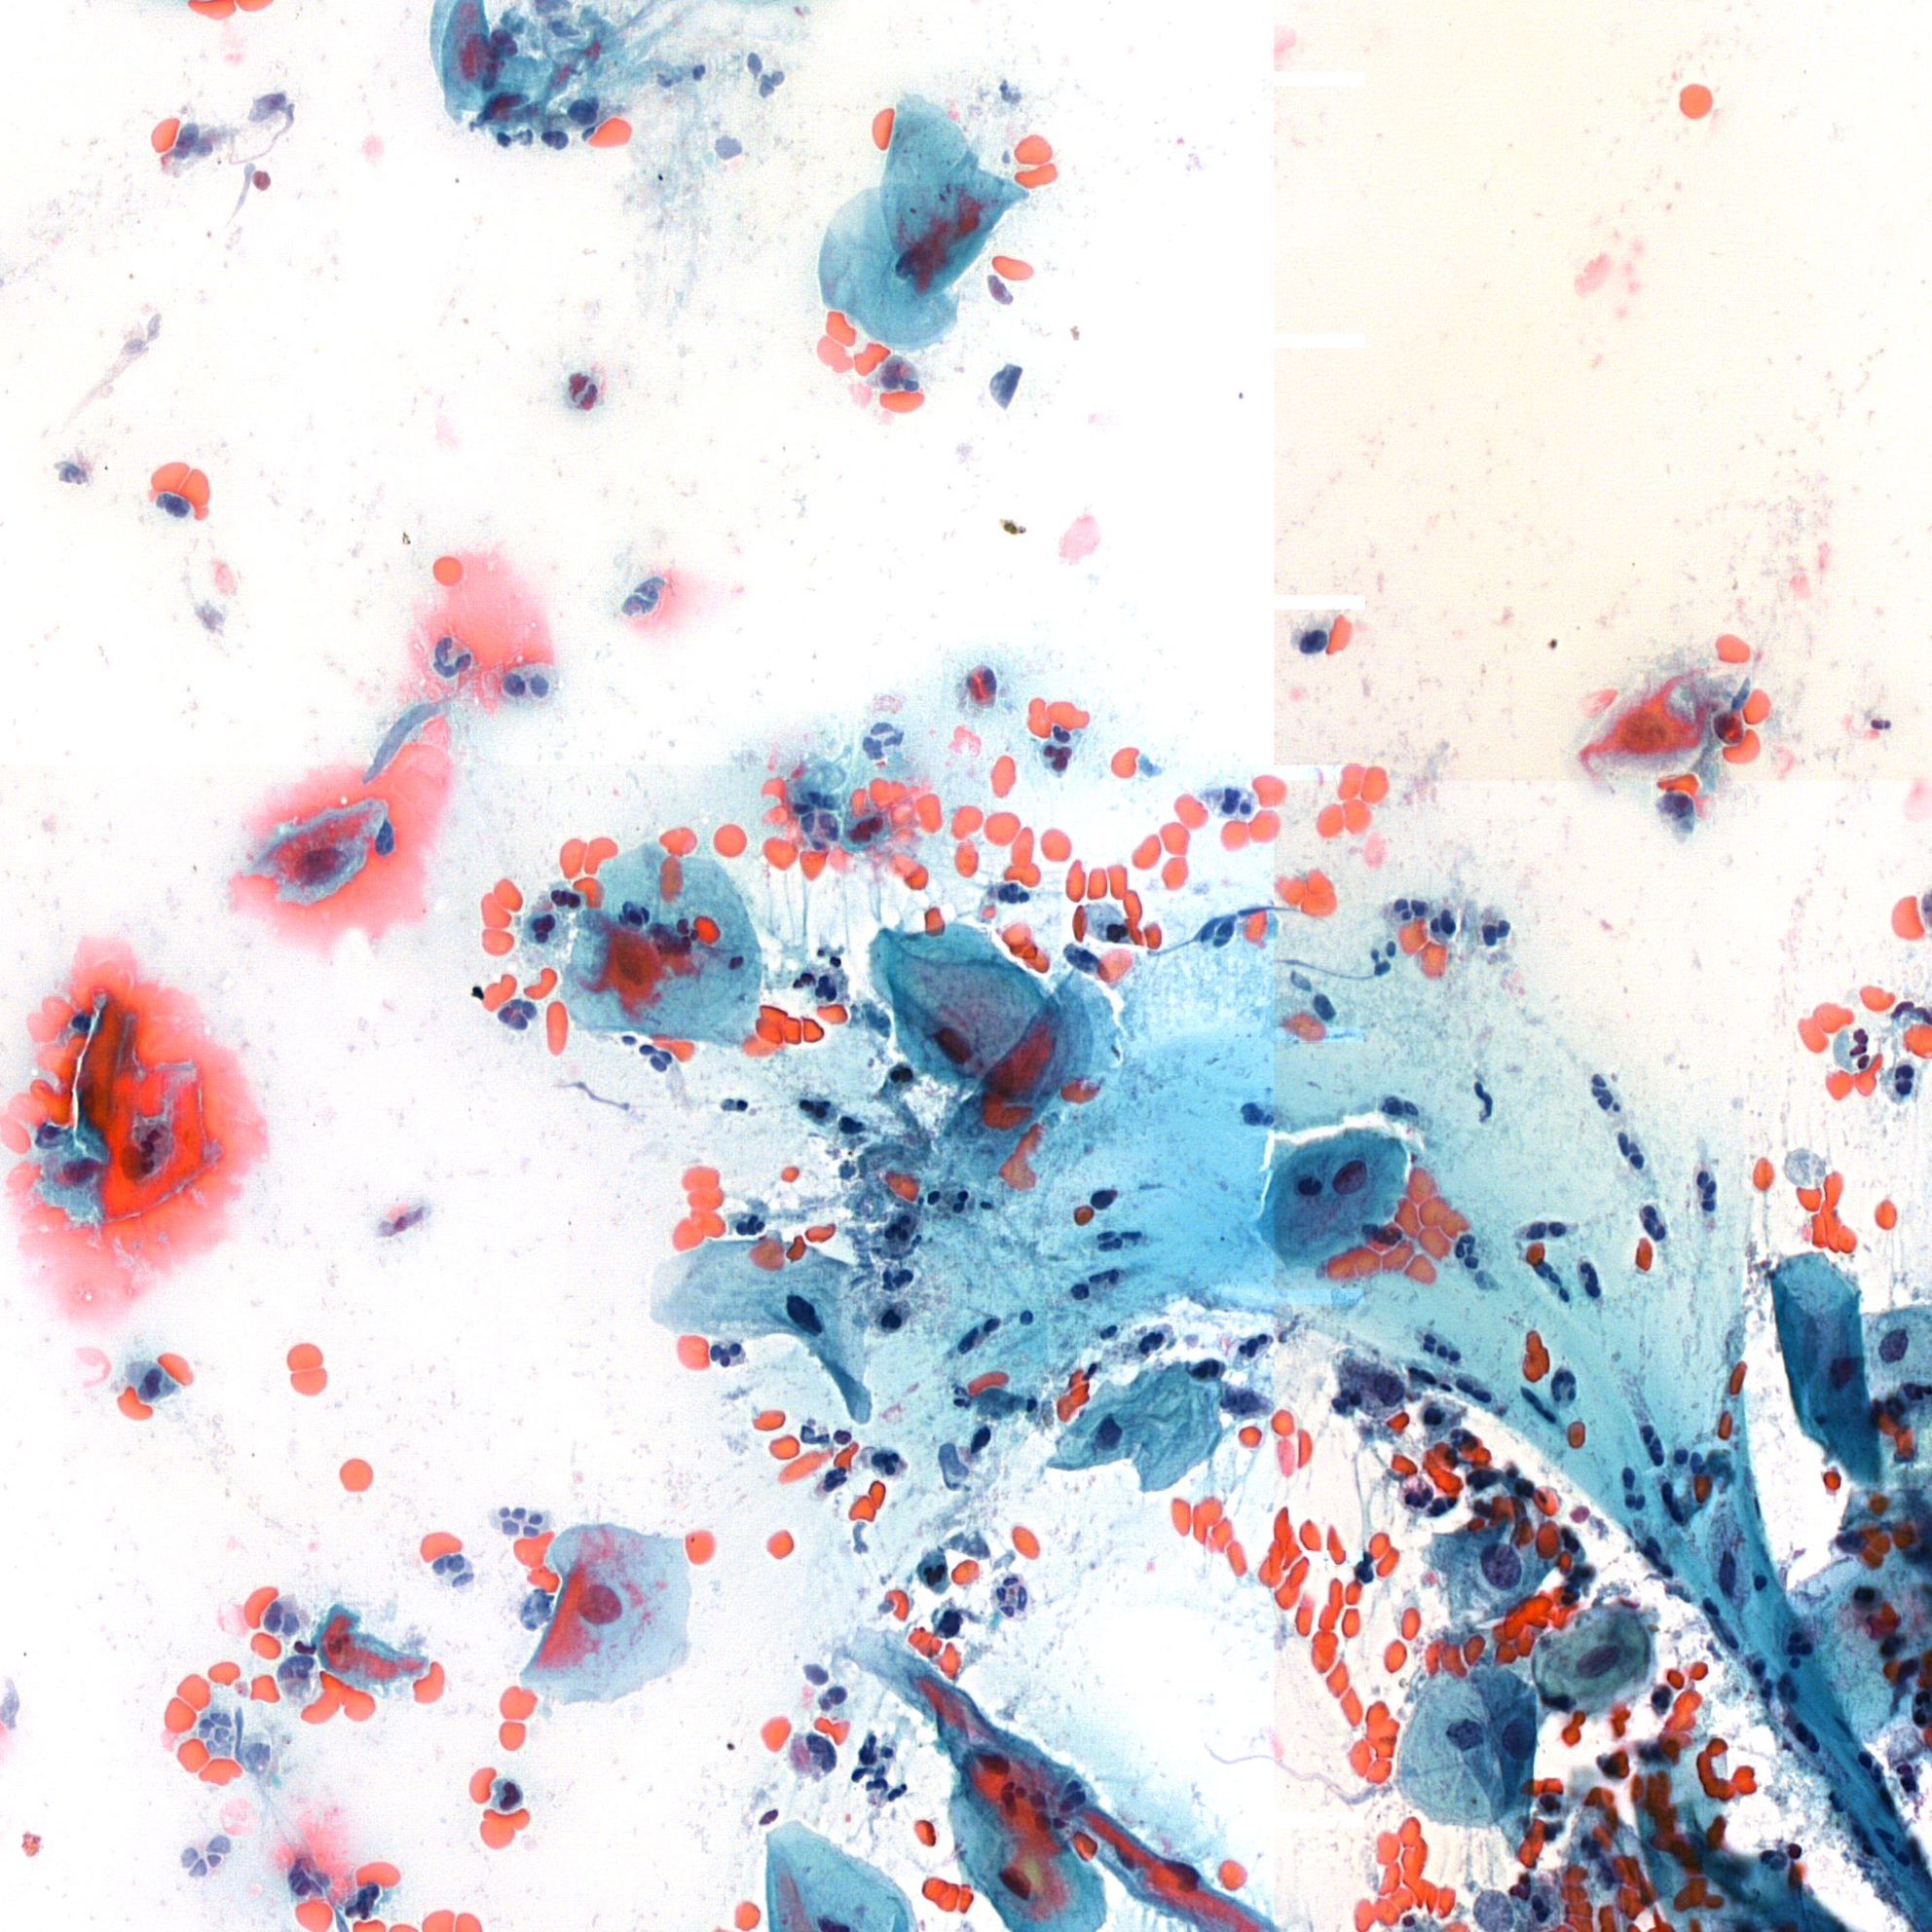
Papanicolaou-stained cervical smear.
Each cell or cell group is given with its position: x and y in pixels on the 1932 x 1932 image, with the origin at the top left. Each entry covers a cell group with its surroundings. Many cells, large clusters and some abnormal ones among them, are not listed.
Epithelial cell abnormality: x=747, y=1290; x=1492, y=1558; x=605, y=1613
Normal, NILM: x=911, y=224; x=1022, y=1781